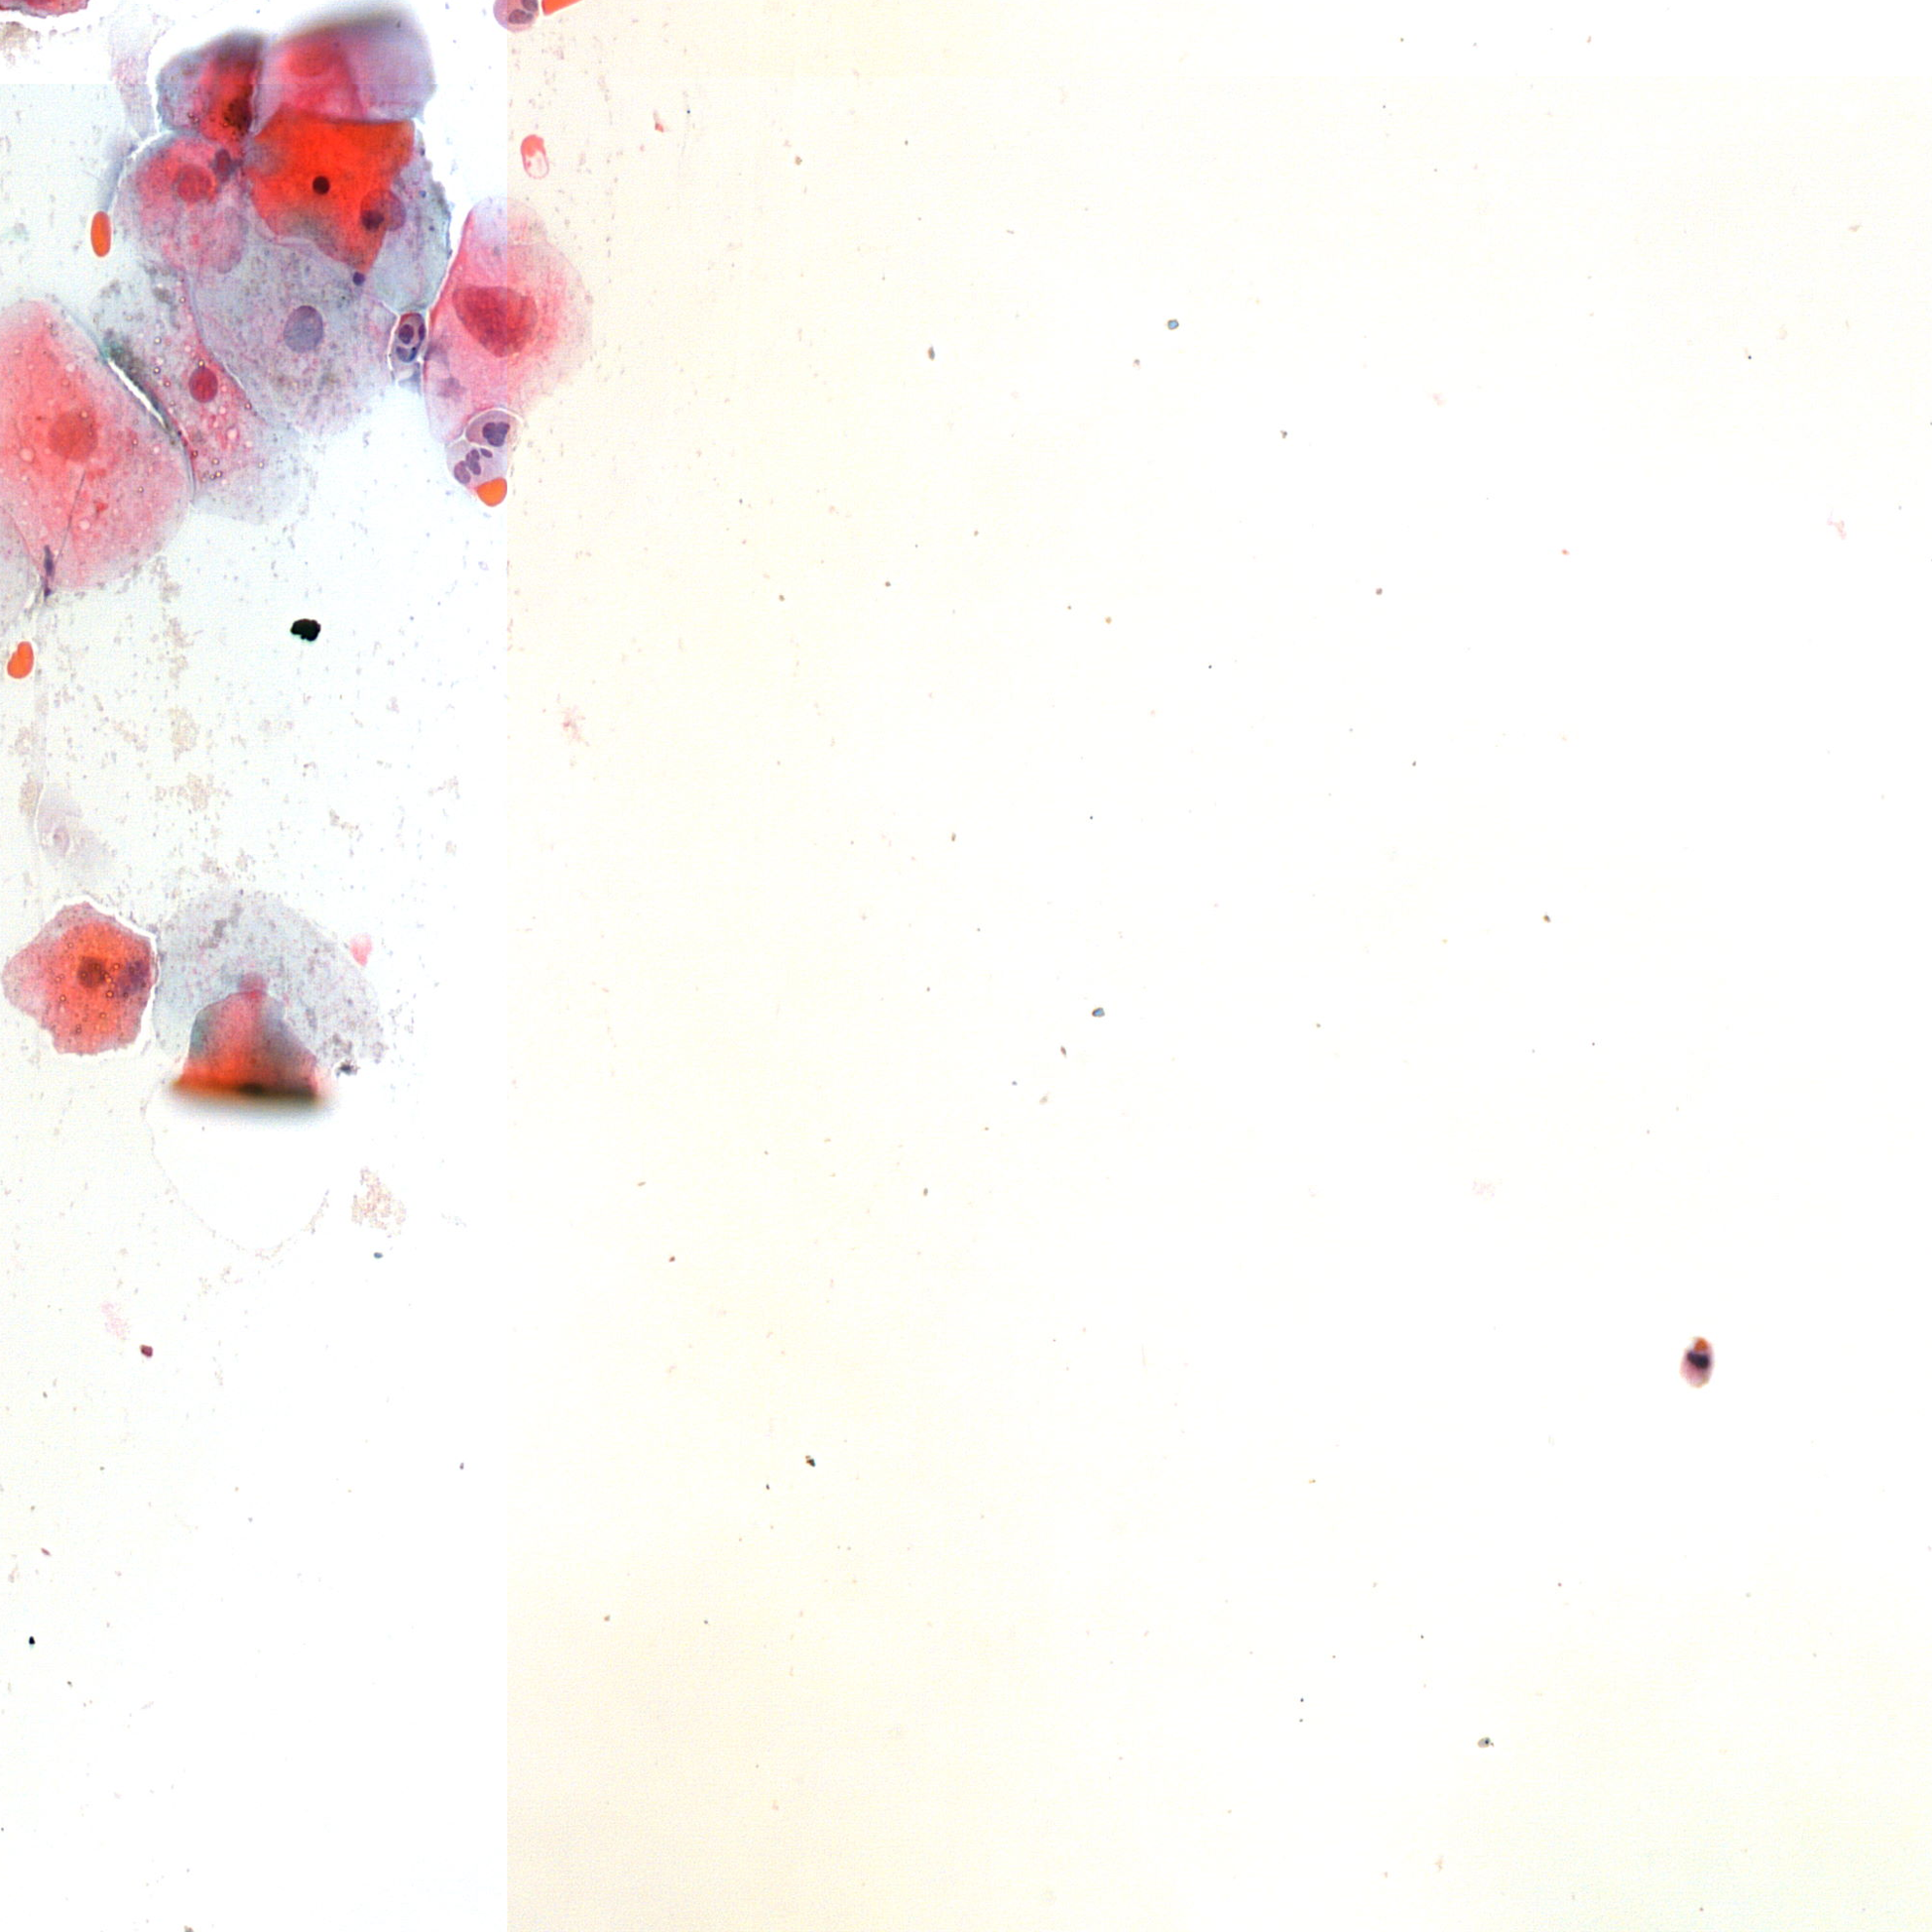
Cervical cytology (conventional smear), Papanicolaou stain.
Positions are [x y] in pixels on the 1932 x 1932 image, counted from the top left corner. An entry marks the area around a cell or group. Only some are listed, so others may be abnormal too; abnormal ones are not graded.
Abnormal epithelial cells: [491 348]
Normal cells (NILM): [83 981]